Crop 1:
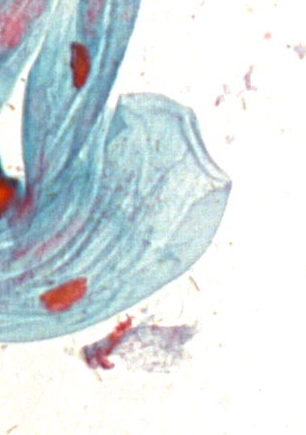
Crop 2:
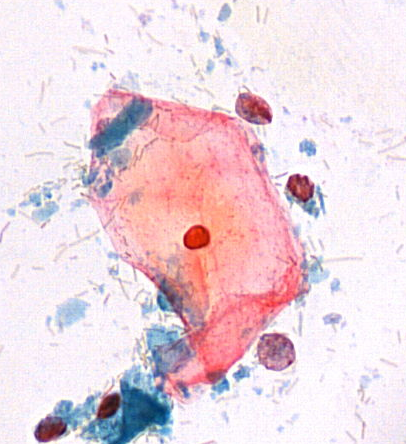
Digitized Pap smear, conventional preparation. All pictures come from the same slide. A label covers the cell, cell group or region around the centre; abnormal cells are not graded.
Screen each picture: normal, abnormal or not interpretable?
Crop 1: normal, NILM
Crop 2: normal, NILM